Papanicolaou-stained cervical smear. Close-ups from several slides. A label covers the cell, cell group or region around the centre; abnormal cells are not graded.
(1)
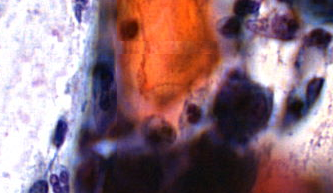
Interpretation: unsuitable for assessment.
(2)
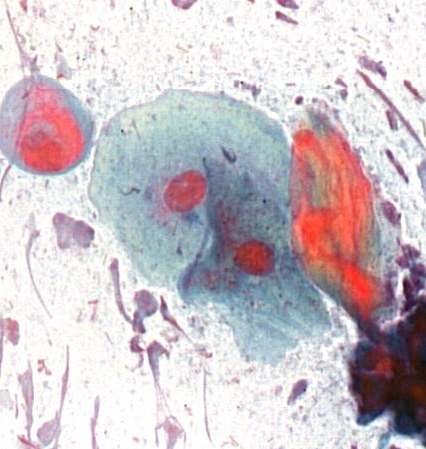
Read as no epithelial abnormality (NILM).